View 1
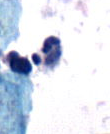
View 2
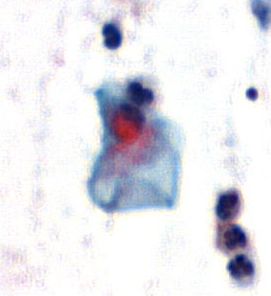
Cervical cytology (conventional smear), Papanicolaou stain.
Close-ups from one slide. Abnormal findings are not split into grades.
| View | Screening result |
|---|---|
| 1 | unsuitable for assessment |
| 2 | unsuitable for assessment |